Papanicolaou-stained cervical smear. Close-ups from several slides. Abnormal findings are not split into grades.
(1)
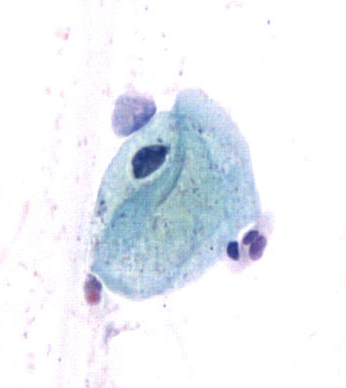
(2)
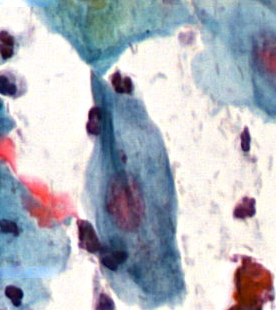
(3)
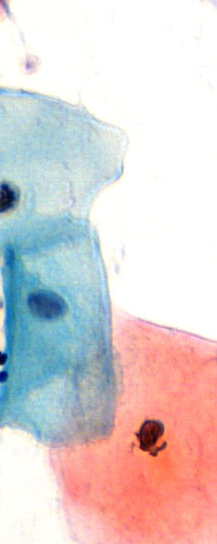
Image 1: abnormal cells (epithelial cell abnormality)
Image 2: abnormal cells (epithelial cell abnormality)
Image 3: normal, NILM